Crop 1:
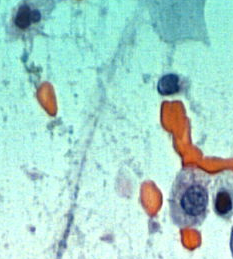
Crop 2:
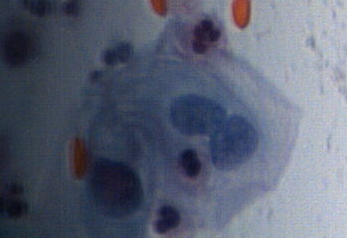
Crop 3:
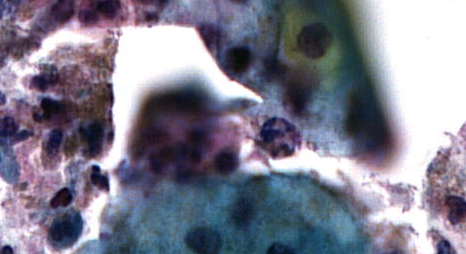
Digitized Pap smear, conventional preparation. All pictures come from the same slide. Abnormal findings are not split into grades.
Crop 1: normal cells (NILM)
Crop 2: abnormal cells (epithelial cell abnormality)
Crop 3: normal cells (NILM)